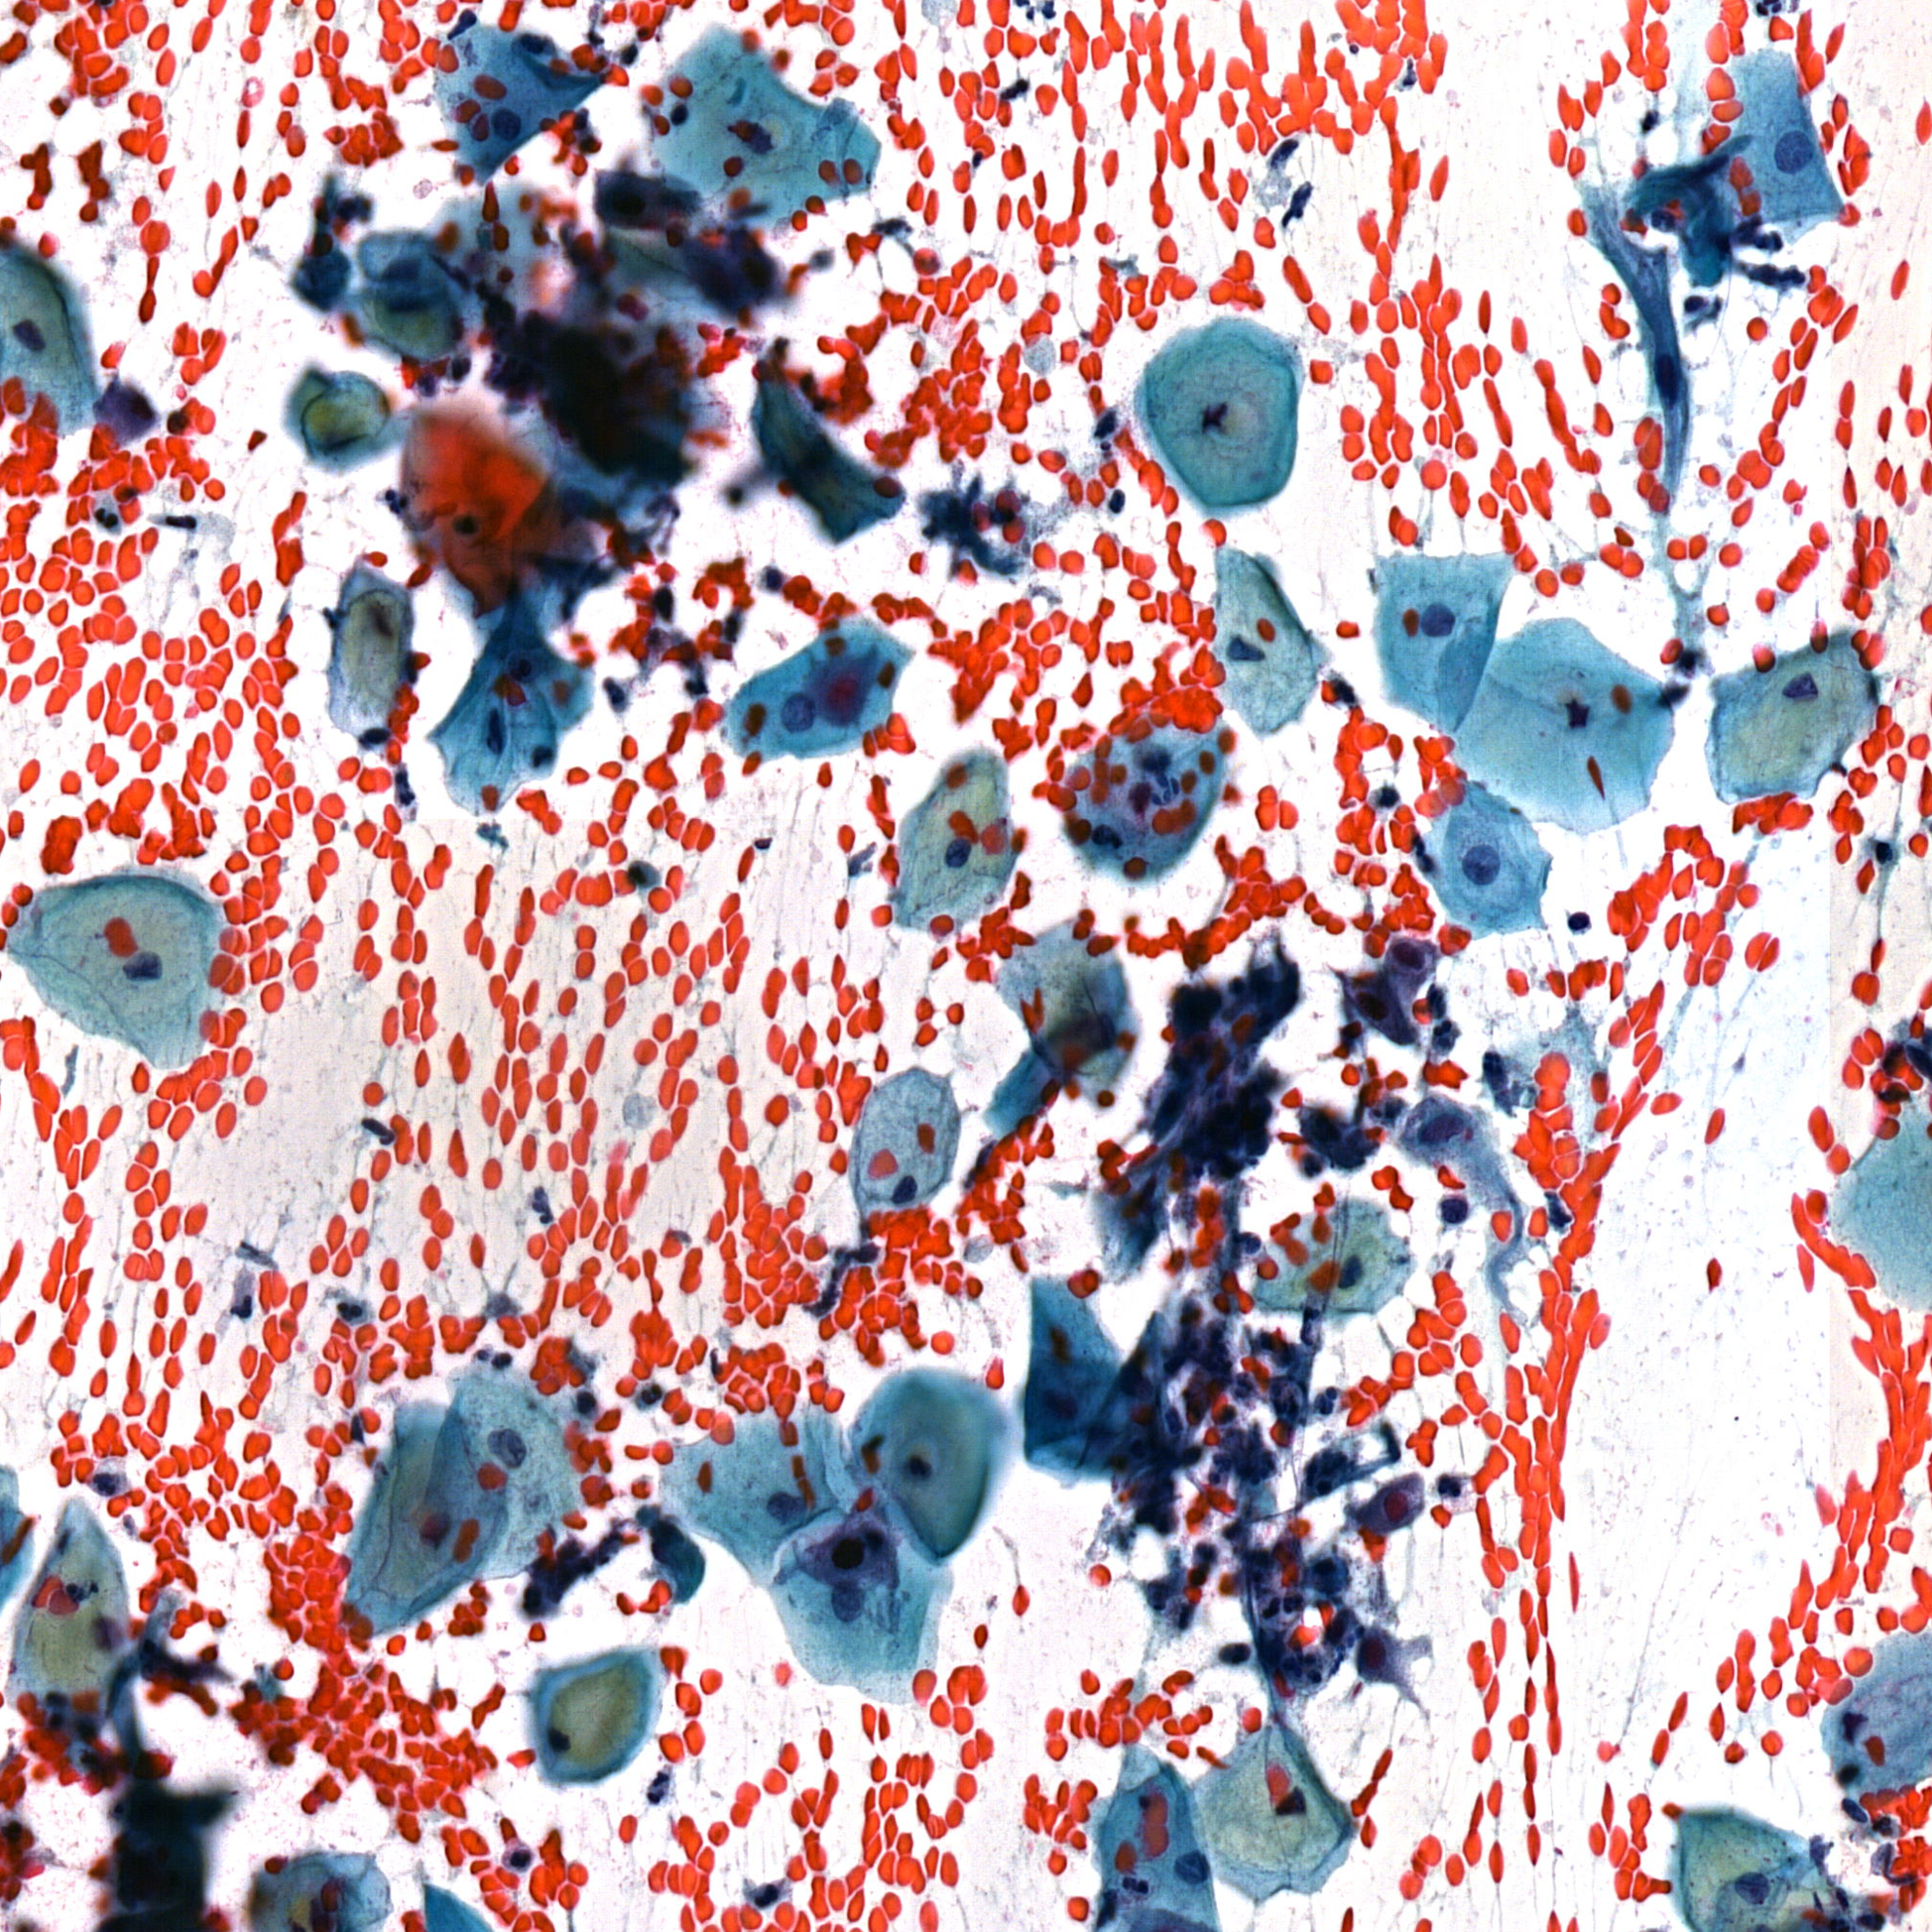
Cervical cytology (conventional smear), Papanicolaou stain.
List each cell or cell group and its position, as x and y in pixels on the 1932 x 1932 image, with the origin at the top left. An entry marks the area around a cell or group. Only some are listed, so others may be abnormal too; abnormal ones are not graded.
1. Normal cells (NILM): x=515, y=96
2. Normal cells (NILM): x=755, y=153
3. Normal cells (NILM): x=1717, y=184
4. Normal cells (NILM): x=367, y=659
5. Normal cells (NILM): x=810, y=690
6. Normal cells (NILM): x=1517, y=690
7. Normal cells (NILM): x=1779, y=724
8. Normal cells (NILM): x=511, y=727
9. Normal cells (NILM): x=957, y=848
10. Normal cells (NILM): x=1071, y=1008
11. Normal cells (NILM): x=901, y=1140
12. Normal cells (NILM): x=1496, y=1200
13. Normal cells (NILM): x=1369, y=1262
14. Normal cells (NILM): x=425, y=1503
15. Normal cells (NILM): x=601, y=1719
16. Normal cells (NILM): x=1227, y=1795
17. Normal cells (NILM): x=1752, y=1871
18. Normal cells (NILM): x=358, y=1895